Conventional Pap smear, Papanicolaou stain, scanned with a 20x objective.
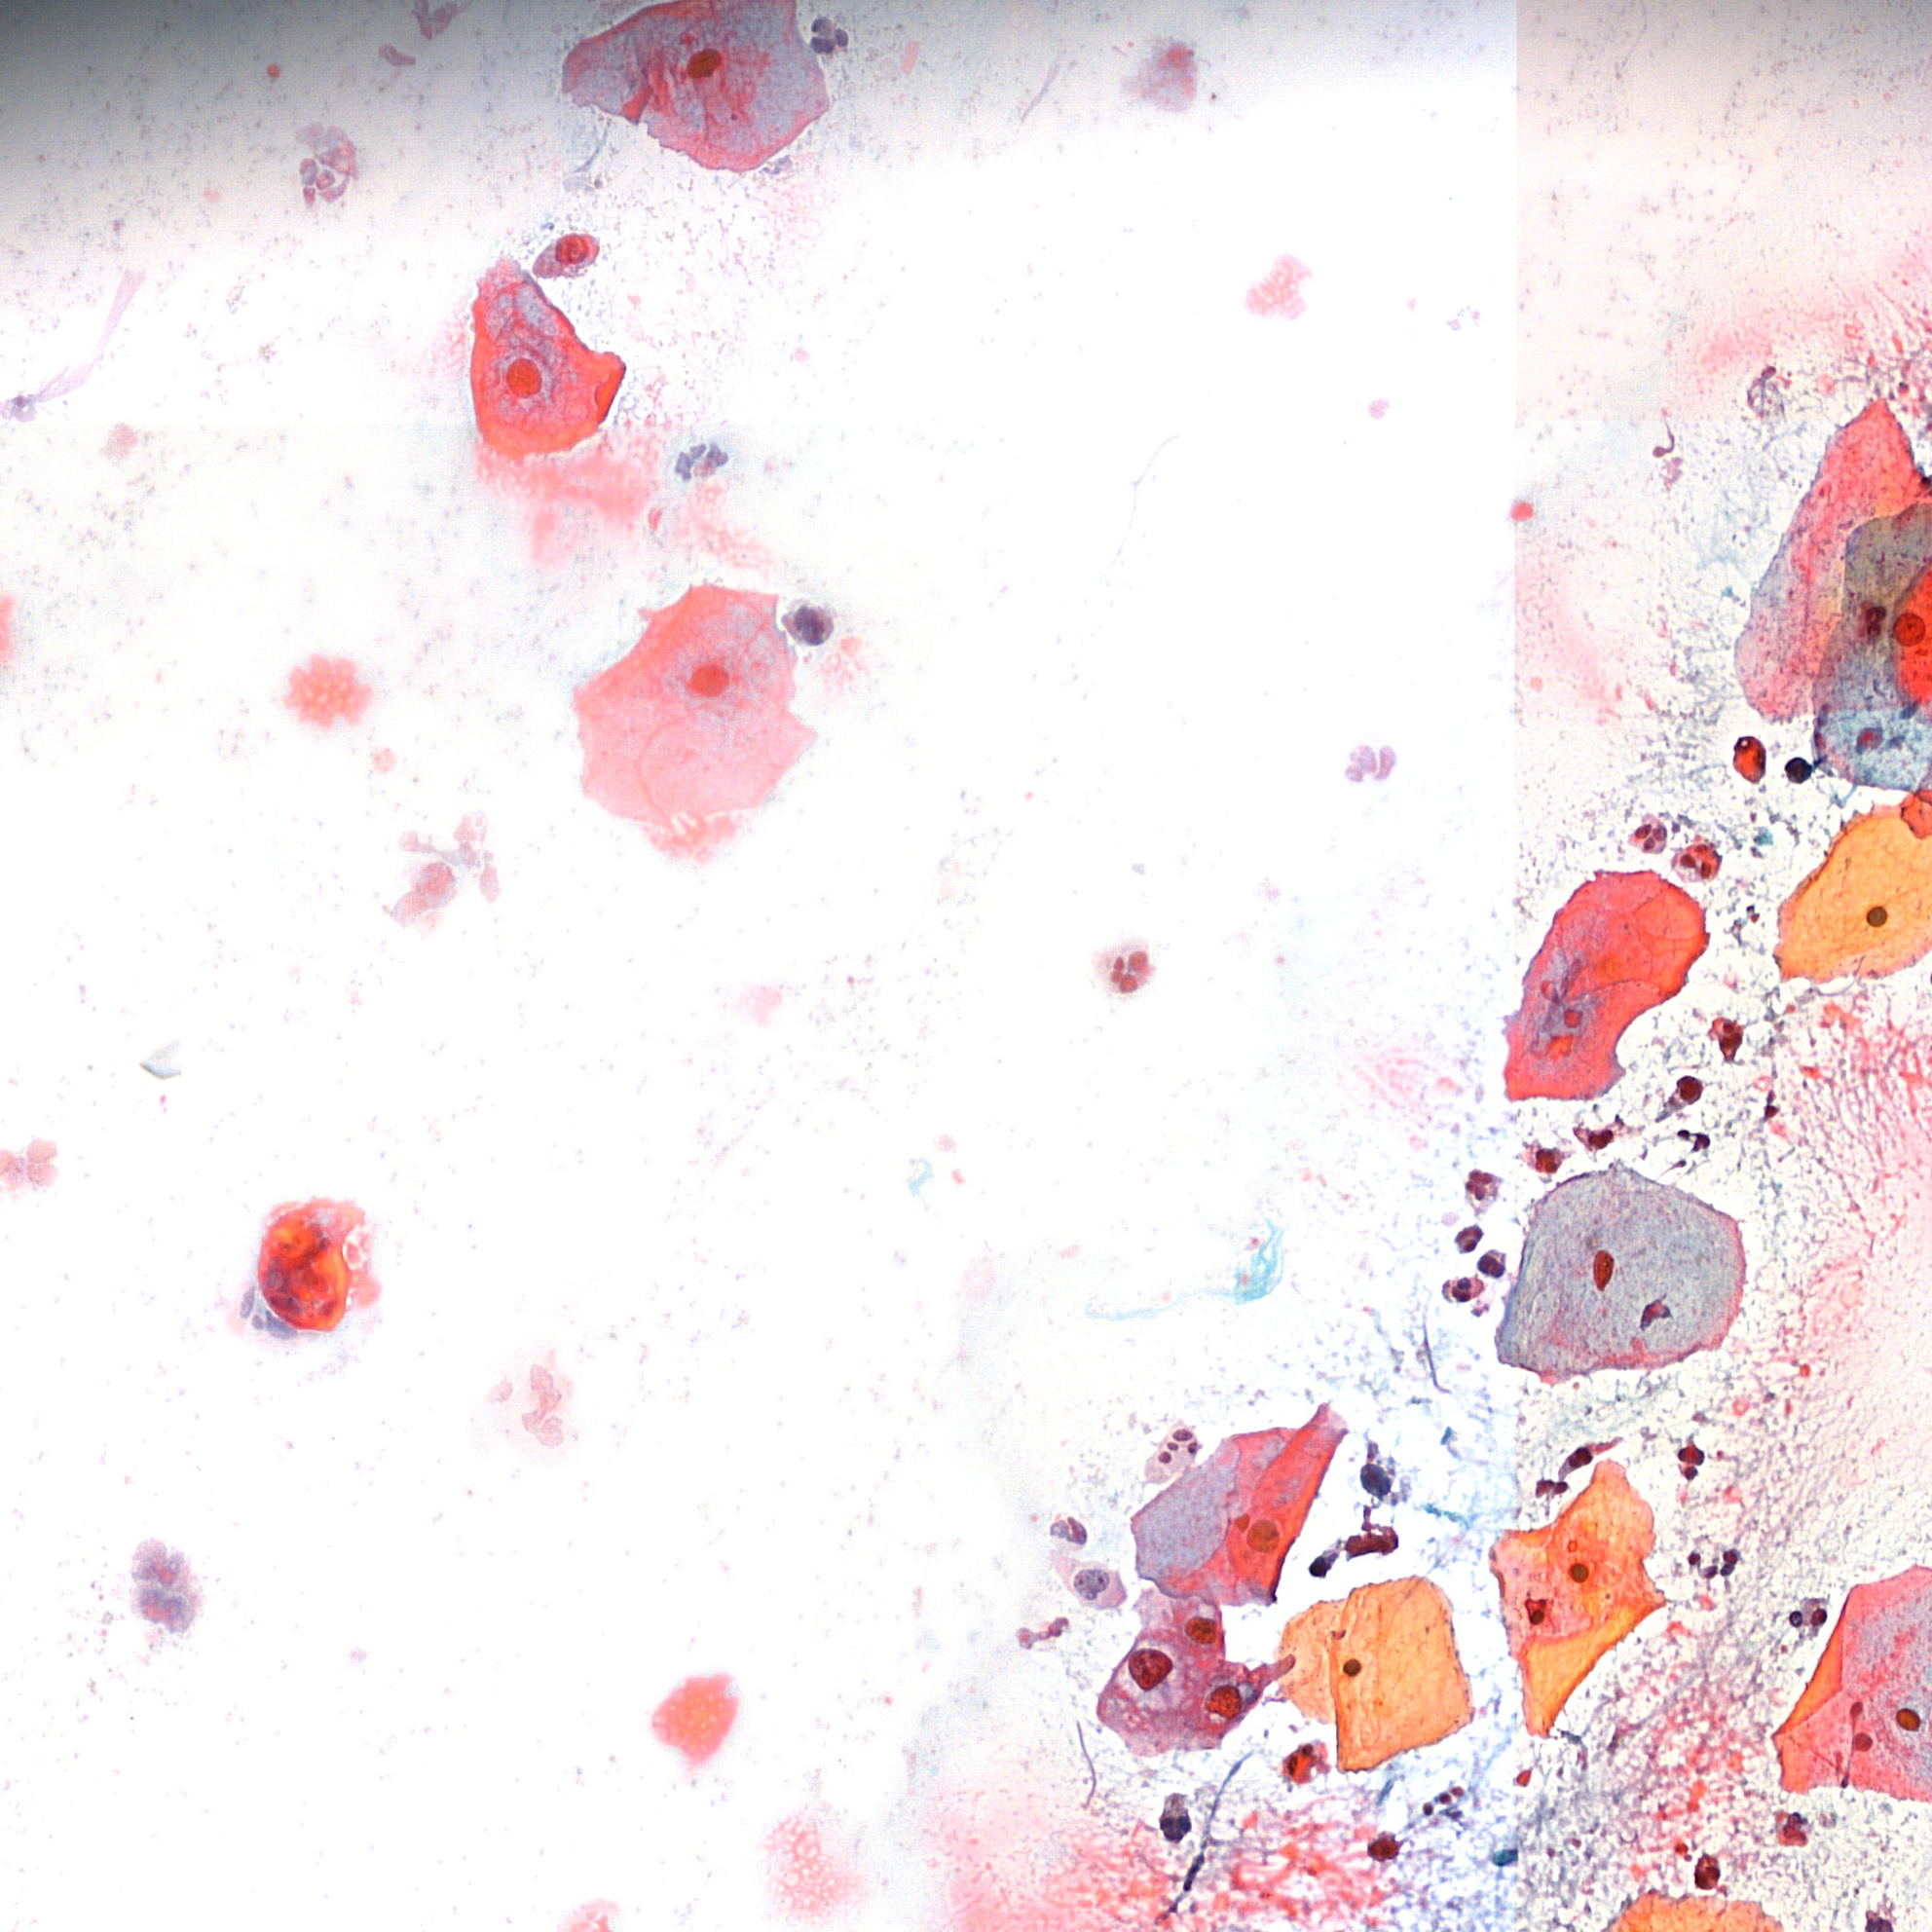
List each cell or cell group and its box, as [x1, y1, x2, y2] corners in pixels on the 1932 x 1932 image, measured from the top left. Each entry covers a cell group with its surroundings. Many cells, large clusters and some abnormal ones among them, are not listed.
Abnormal cells (epithelial cell abnormality) at [1014, 1539, 1335, 1834]